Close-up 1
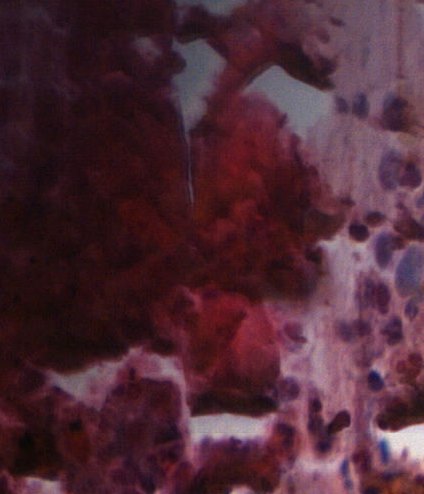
Cervical cytology (conventional smear), Papanicolaou stain.
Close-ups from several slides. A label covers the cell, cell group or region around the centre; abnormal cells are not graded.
Interpretation: not suitable for evaluation.
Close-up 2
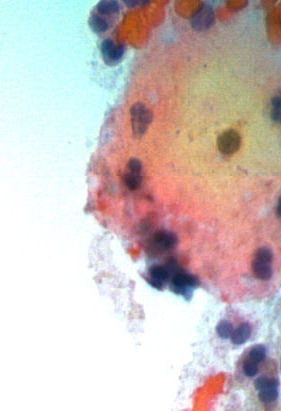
Classified as negative for intraepithelial lesion or malignancy (NILM).